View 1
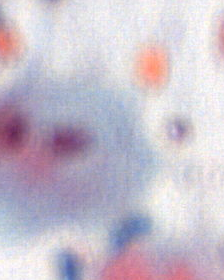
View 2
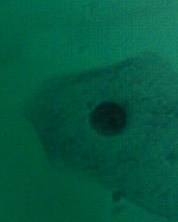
Conventional Pap smear, Papanicolaou stain, scanned with a 20x objective.
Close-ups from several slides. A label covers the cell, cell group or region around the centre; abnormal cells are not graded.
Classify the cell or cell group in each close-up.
View 1: unsuitable for assessment
View 2: normal, NILM